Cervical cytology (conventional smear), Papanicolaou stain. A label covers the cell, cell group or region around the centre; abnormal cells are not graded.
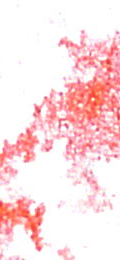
Interpretation: not interpretable.